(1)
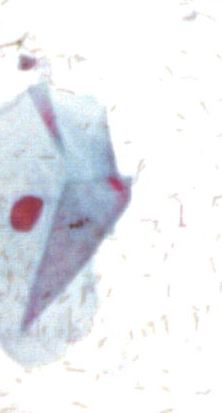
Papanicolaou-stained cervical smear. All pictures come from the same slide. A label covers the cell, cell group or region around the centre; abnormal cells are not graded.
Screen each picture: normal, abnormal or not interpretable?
Interpretation: not suitable for evaluation.
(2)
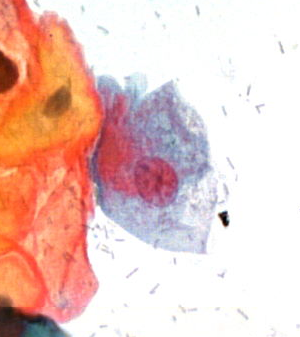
Normal, NILM.
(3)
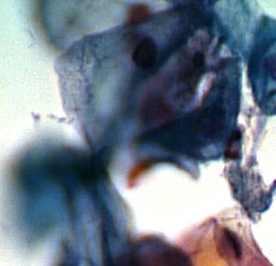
Not suitable for evaluation.
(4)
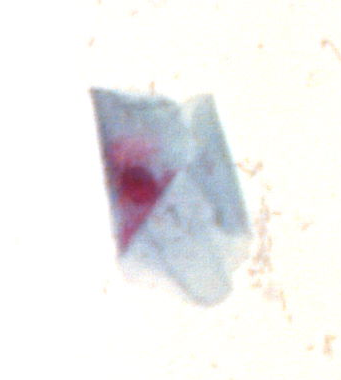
Classified as not suitable for evaluation.
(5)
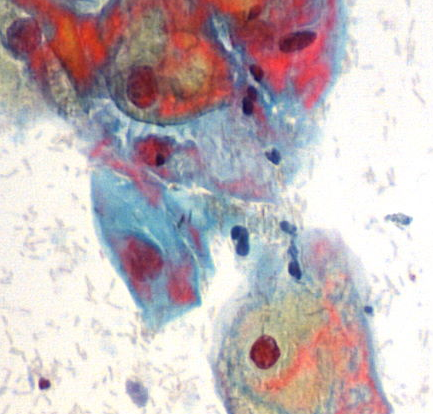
Seen here: normal, NILM.
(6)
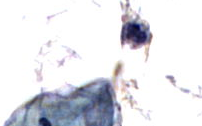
Interpretation: not suitable for evaluation.